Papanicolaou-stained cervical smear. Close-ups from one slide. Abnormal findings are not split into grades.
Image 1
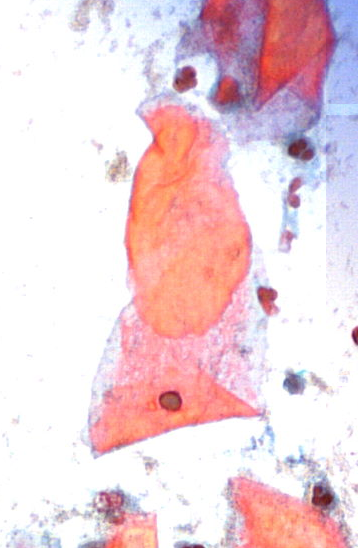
Classified as no epithelial abnormality (NILM).
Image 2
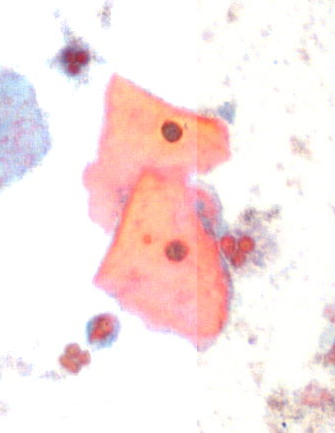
Read as no epithelial abnormality (NILM).
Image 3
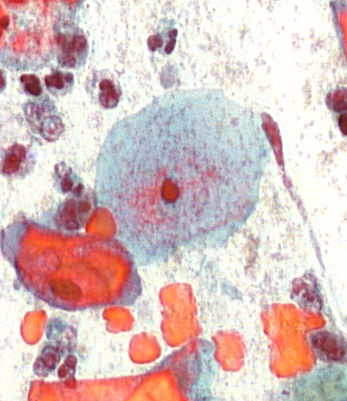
No epithelial abnormality (NILM).
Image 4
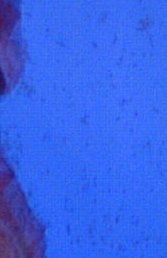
Classified as not suitable for evaluation.
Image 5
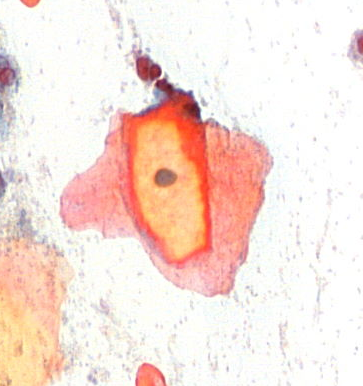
Interpretation: no epithelial abnormality (NILM).